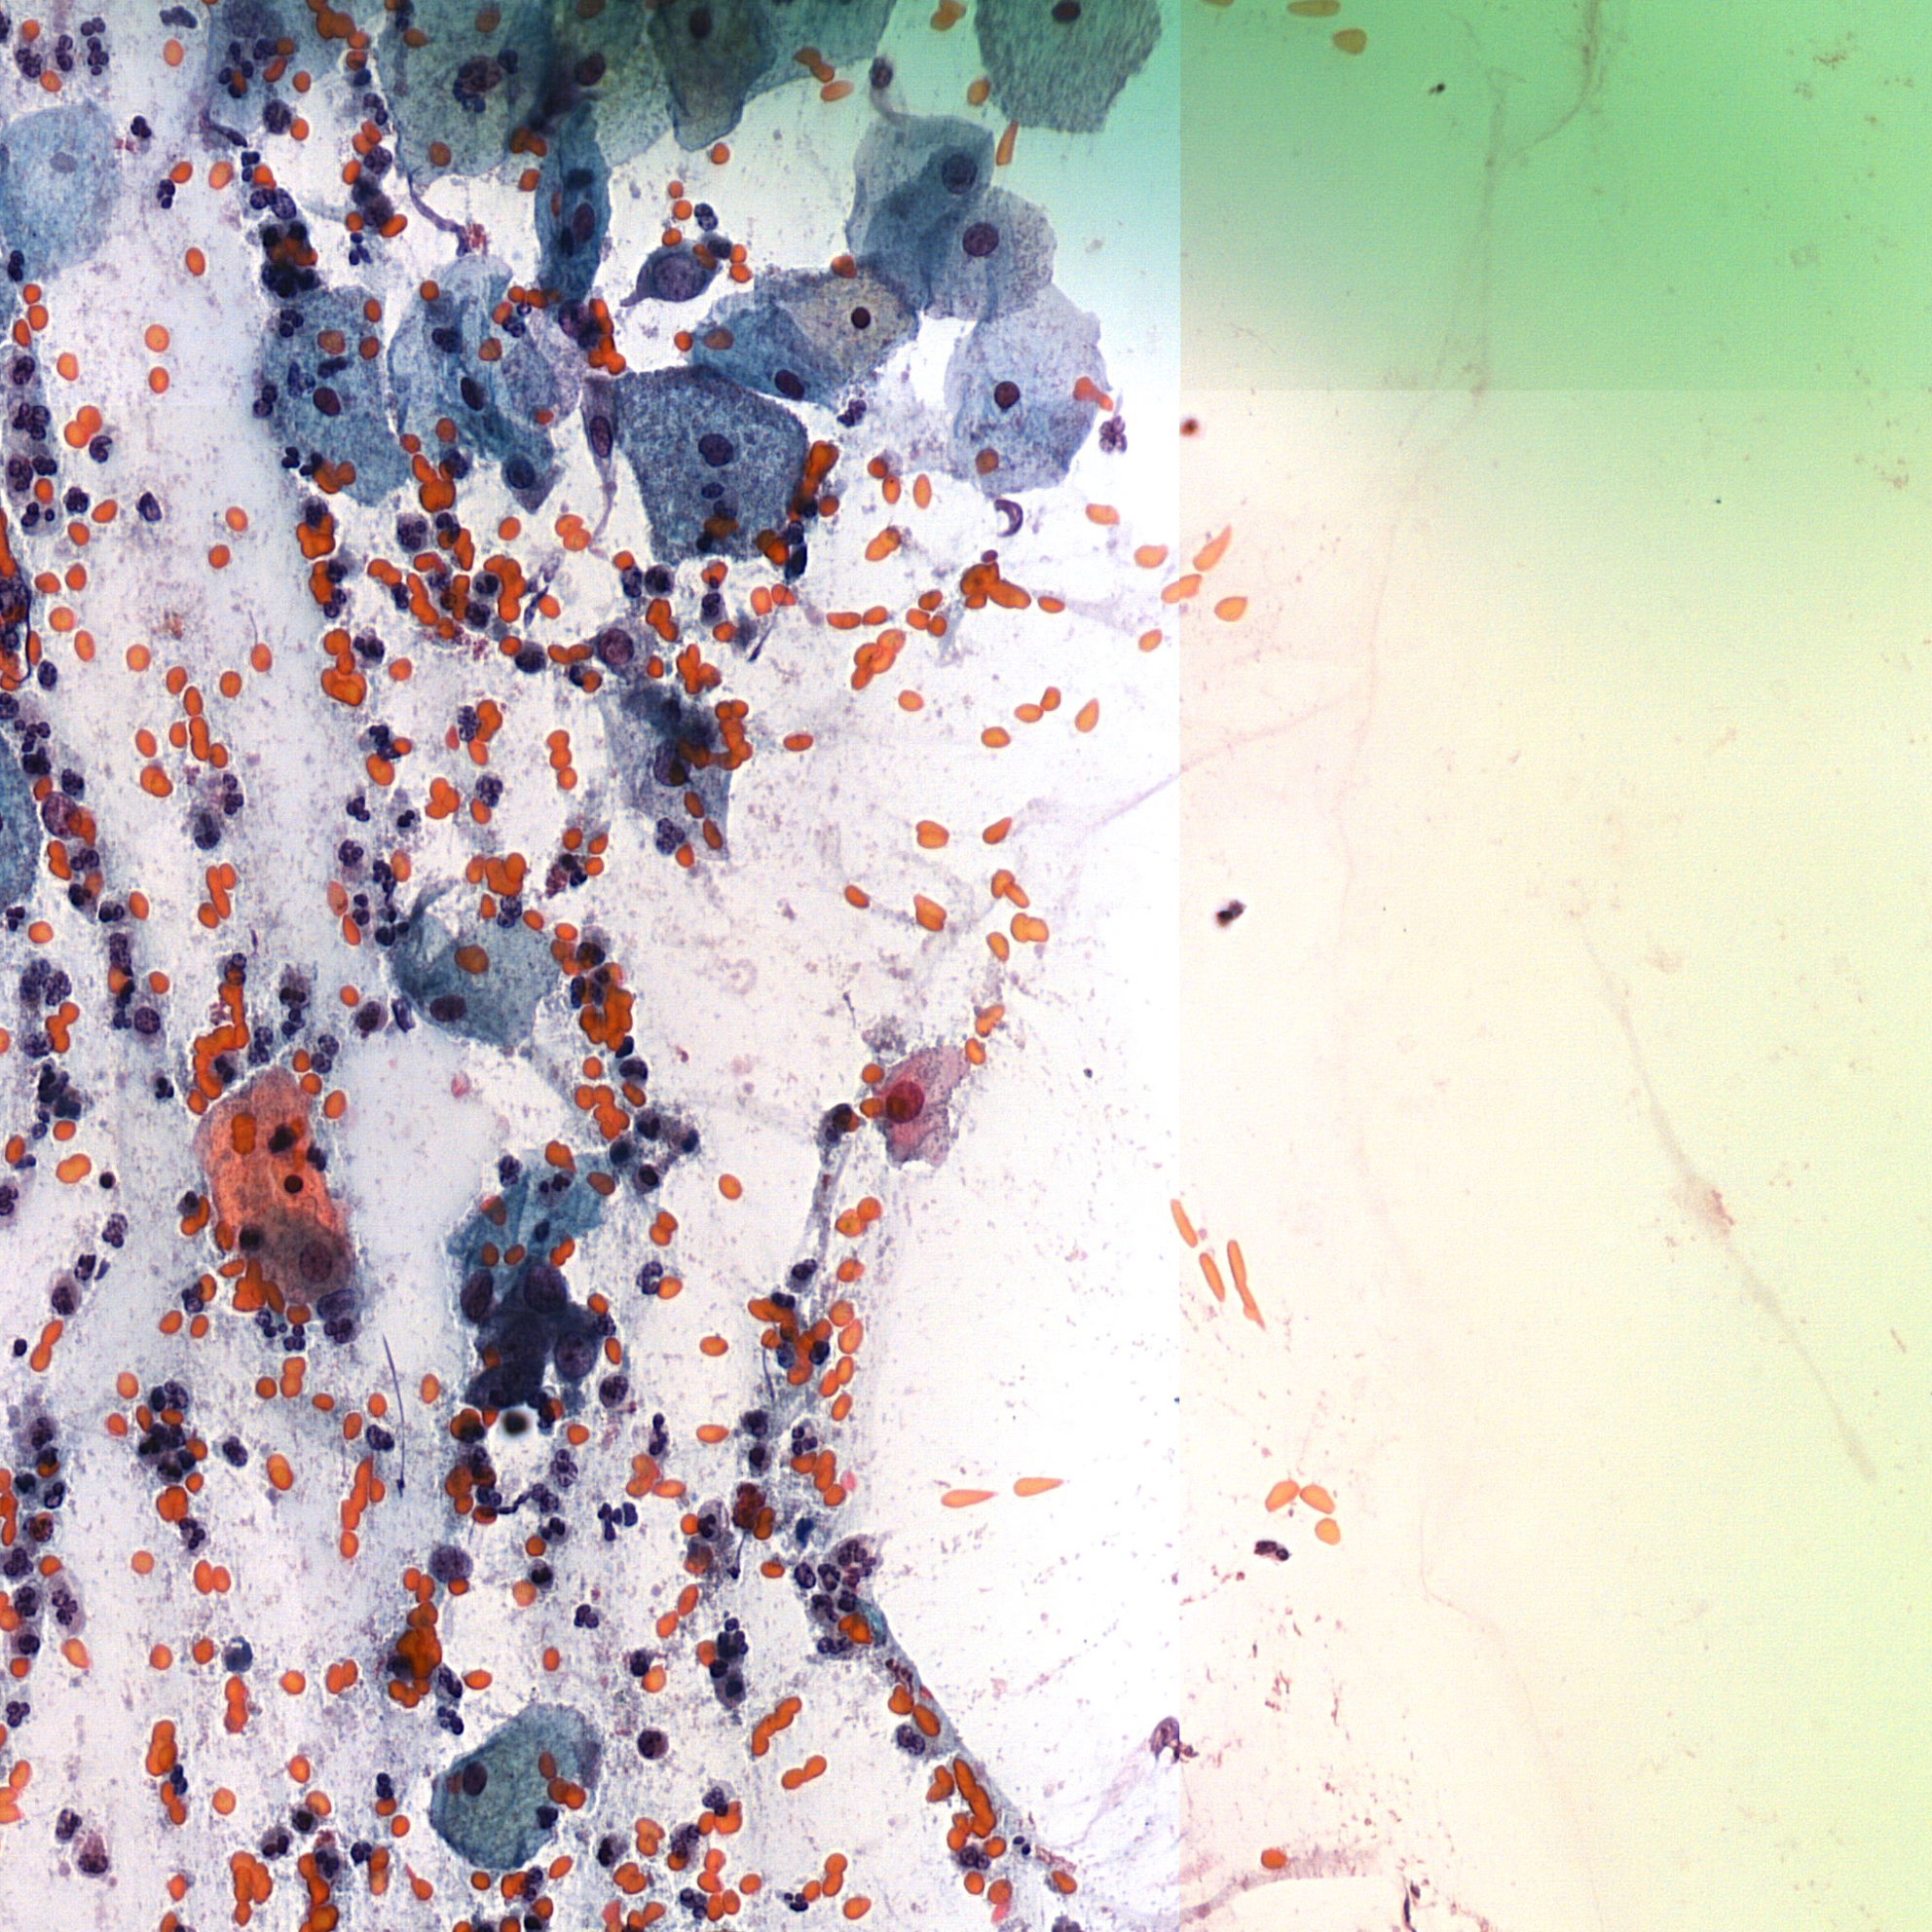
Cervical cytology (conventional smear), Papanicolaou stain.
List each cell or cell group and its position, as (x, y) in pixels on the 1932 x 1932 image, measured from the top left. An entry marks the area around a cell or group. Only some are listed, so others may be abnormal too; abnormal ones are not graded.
No epithelial abnormality (NILM): (1037, 56); (473, 976); (279, 1202); (513, 1781)
Not suitable for evaluation: (56, 218); (13, 858); (566, 1197)